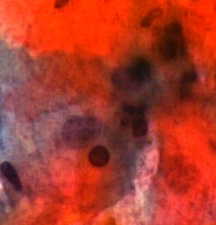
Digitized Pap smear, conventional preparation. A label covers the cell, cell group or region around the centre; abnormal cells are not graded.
Not suitable for evaluation.